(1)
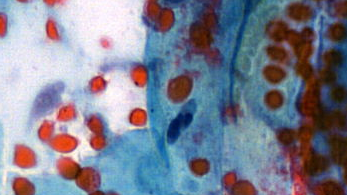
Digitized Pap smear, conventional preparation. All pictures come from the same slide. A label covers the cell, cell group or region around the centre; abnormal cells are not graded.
Interpretation: unsuitable for assessment.
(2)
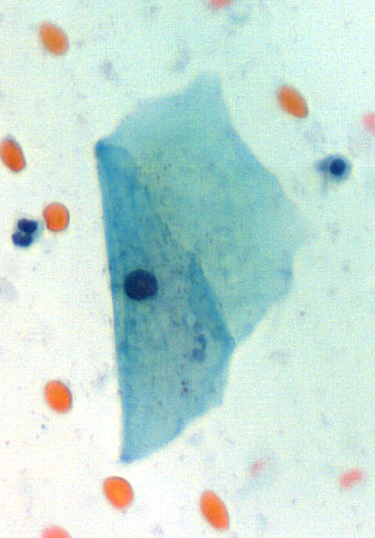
Seen here: normal, NILM.
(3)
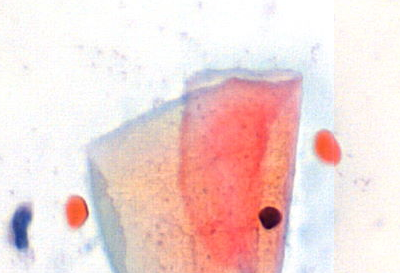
Normal, NILM.
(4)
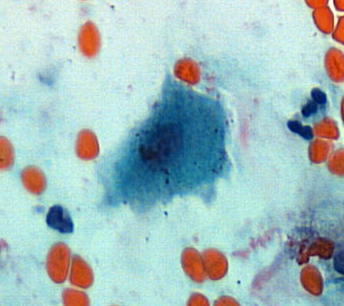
Read as normal, NILM.
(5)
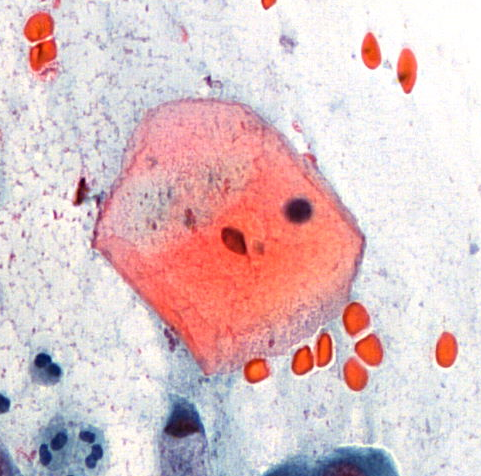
Interpretation: normal, NILM.